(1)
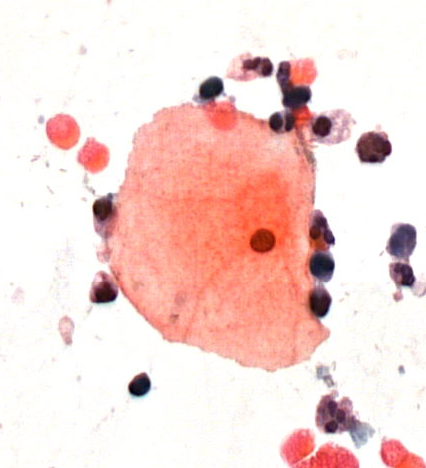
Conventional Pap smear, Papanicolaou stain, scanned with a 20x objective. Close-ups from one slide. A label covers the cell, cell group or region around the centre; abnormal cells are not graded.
Screening result: no epithelial abnormality (NILM)
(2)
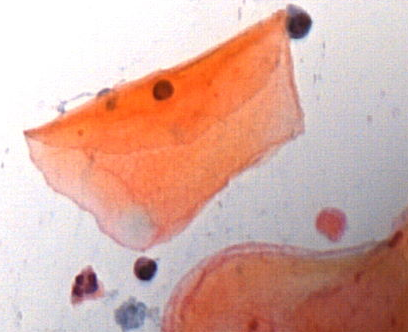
Screening result: no epithelial abnormality (NILM)
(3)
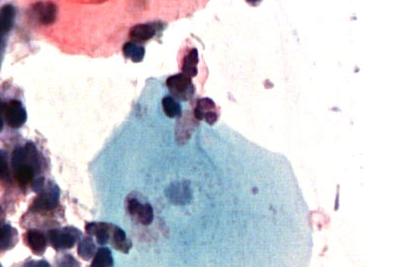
Screening result: no epithelial abnormality (NILM)